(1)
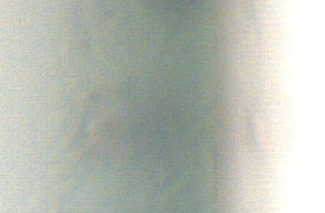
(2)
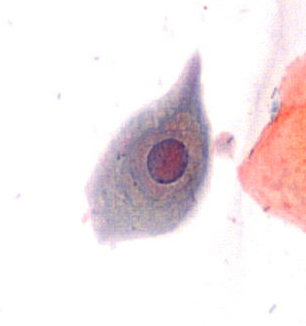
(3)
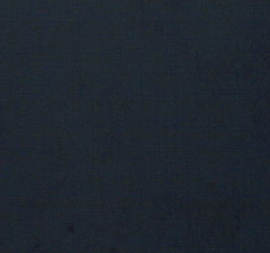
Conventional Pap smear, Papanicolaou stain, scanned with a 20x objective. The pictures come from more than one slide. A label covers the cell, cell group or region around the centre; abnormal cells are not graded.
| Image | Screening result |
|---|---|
| 1 | unsuitable for assessment |
| 2 | normal cells (NILM) |
| 3 | unsuitable for assessment |